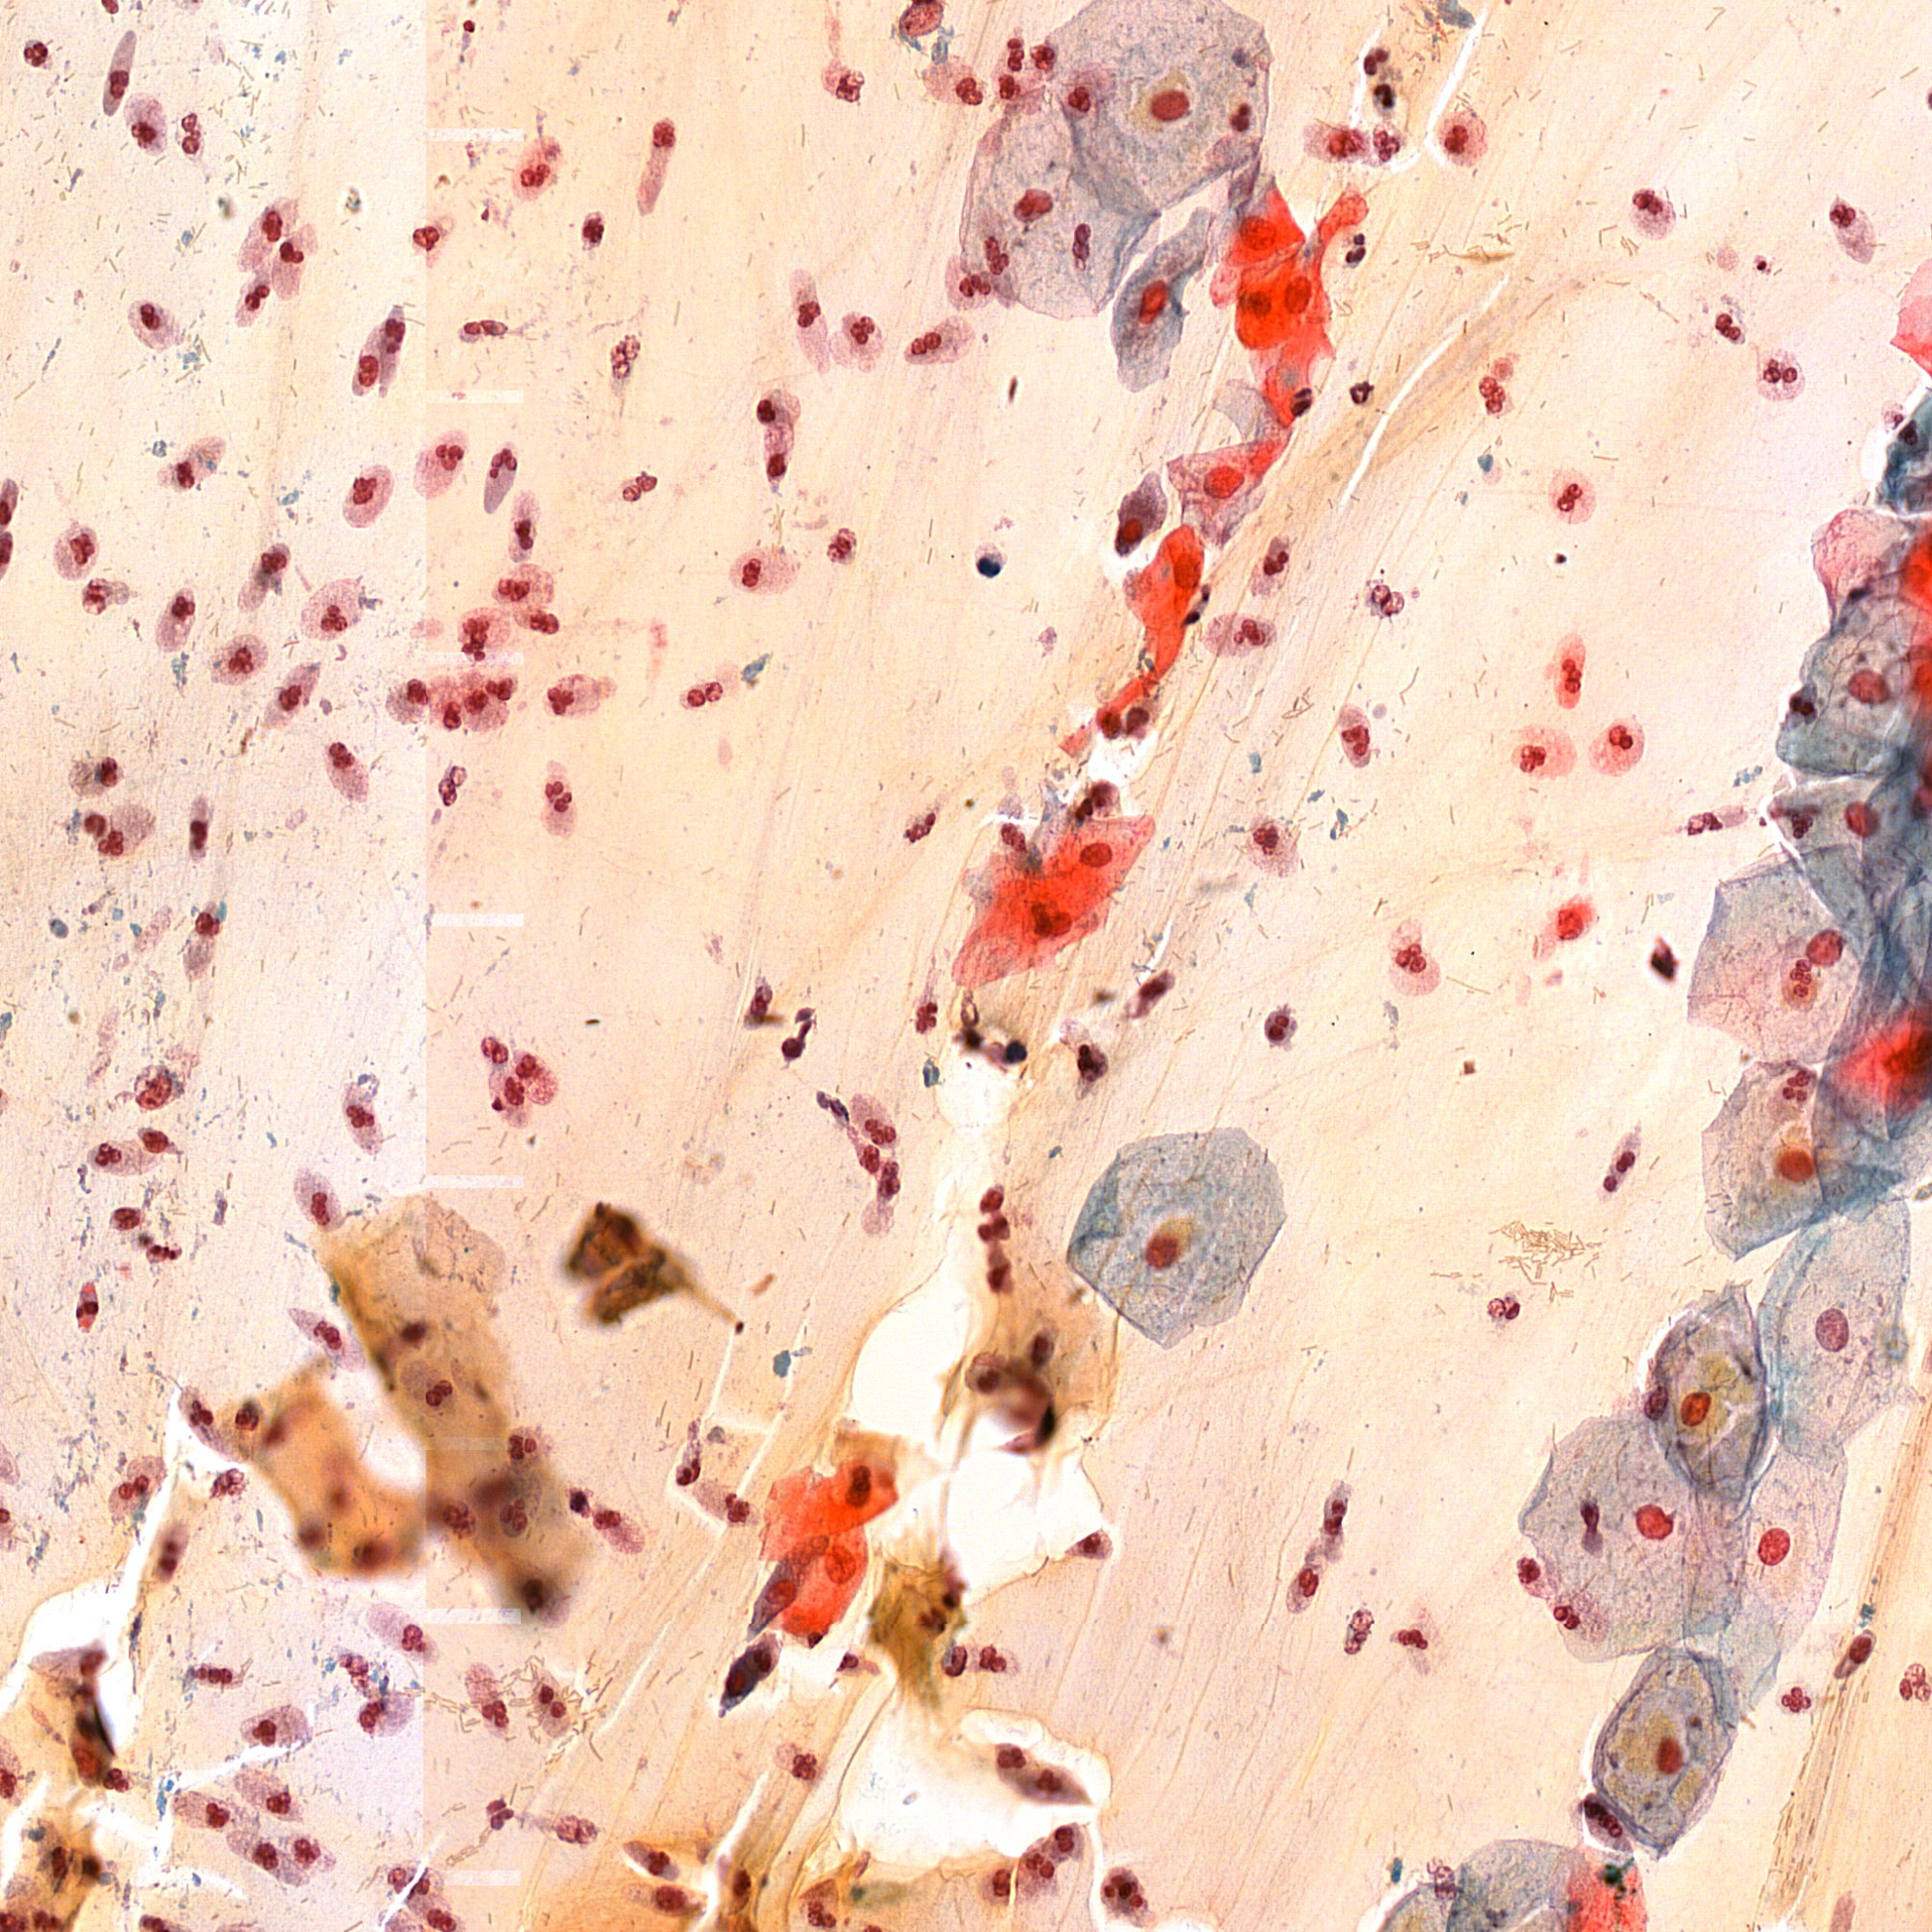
Digitized Pap smear, conventional preparation.
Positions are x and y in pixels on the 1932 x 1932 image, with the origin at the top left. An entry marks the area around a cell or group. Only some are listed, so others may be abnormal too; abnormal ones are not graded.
Abnormal cells (epithelial cell abnormality): x=1277, y=303; x=1199, y=583; x=830, y=1557
Normal cells (NILM): x=98, y=1454
Not suitable for evaluation: x=1054, y=1427